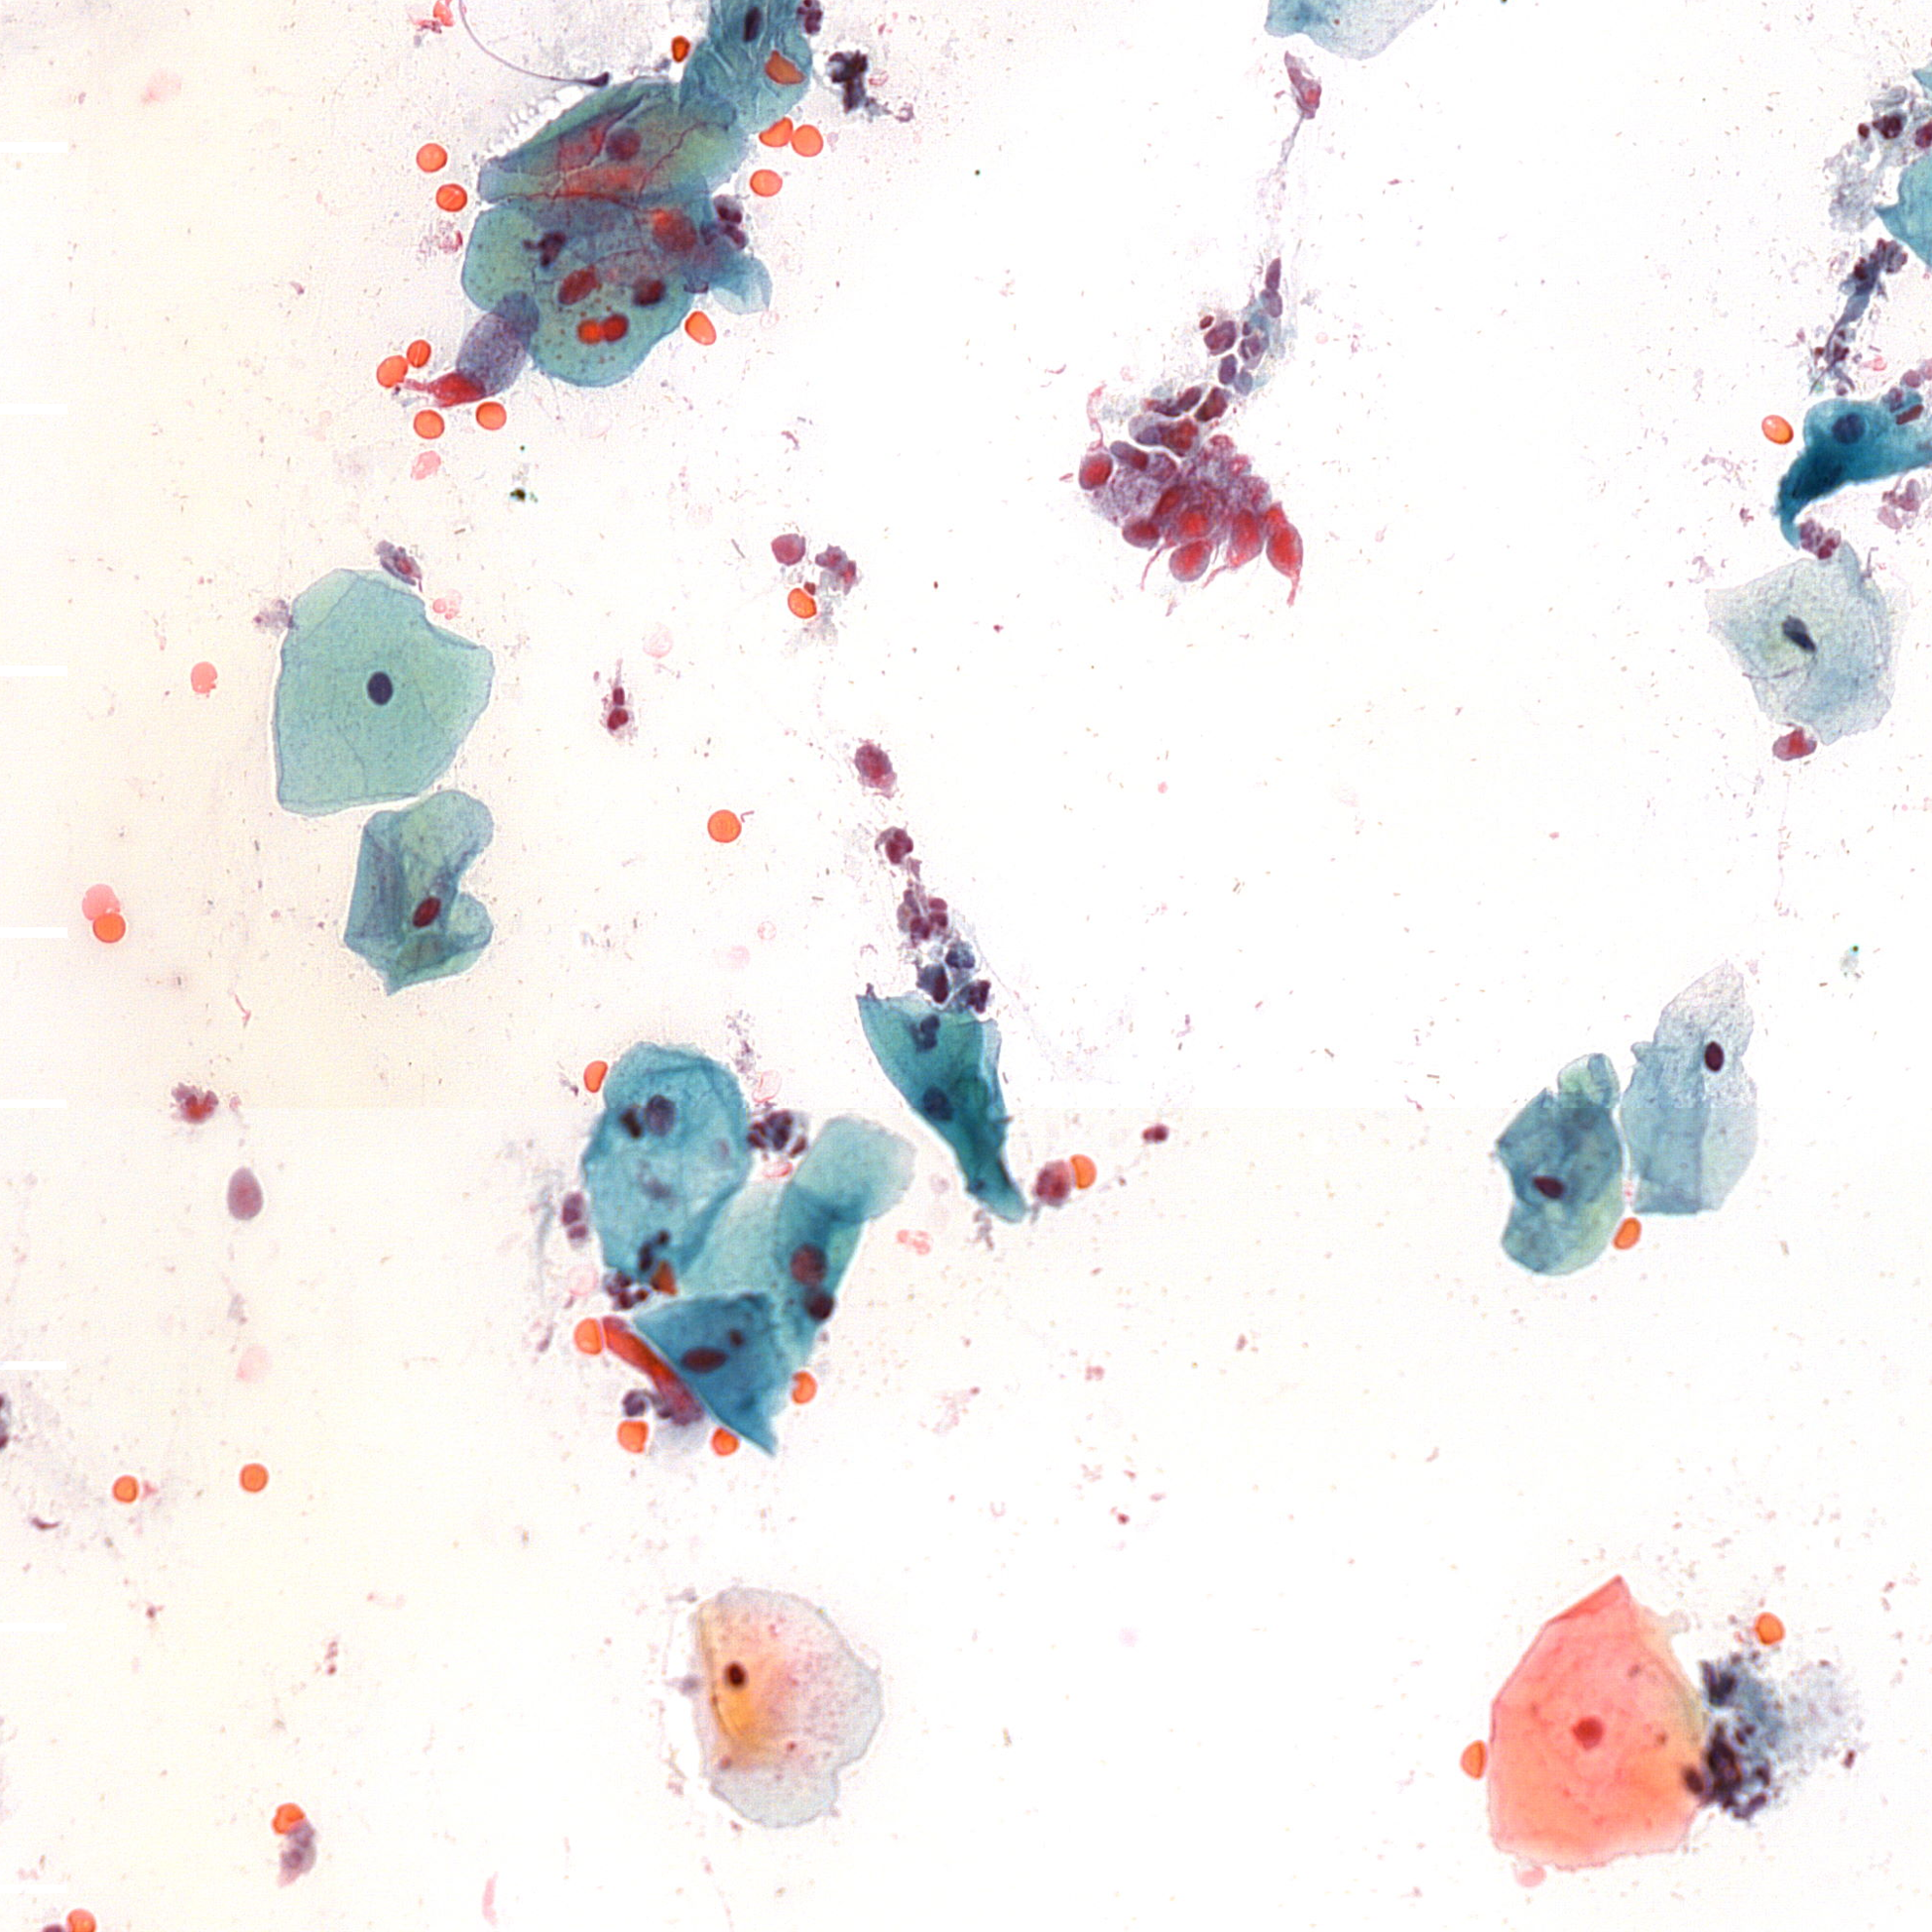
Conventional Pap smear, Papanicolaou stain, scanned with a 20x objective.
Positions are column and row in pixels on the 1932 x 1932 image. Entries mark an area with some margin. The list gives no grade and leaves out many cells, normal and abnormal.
1. Normal cells (NILM): column 1826, row 657
2. Normal cells (NILM): column 380, row 680
3. Normal cells (NILM): column 419, row 890
4. Normal cells (NILM): column 947, row 1092
5. Normal cells (NILM): column 1622, row 1145
6. Normal cells (NILM): column 764, row 1696
7. Normal cells (NILM): column 1628, row 1708